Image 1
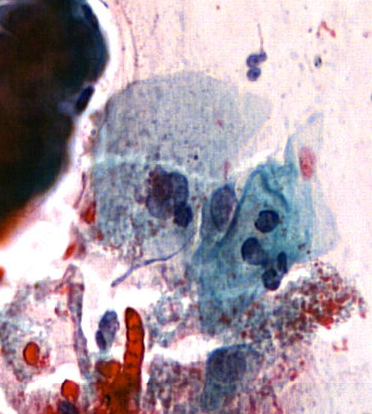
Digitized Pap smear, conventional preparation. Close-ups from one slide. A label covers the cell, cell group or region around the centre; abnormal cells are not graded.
Seen here: normal cells (NILM).
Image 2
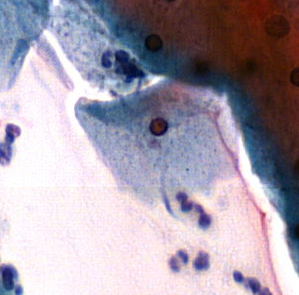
Normal cells (NILM).
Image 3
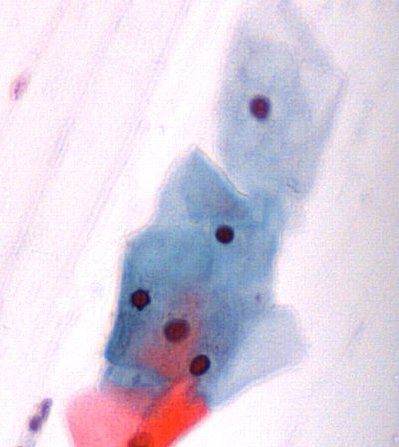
Read as normal cells (NILM).
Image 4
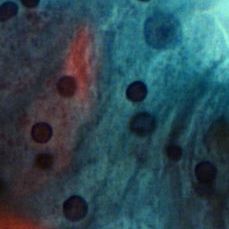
Seen here: normal cells (NILM).
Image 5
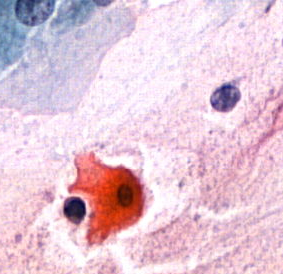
Seen here: normal cells (NILM).